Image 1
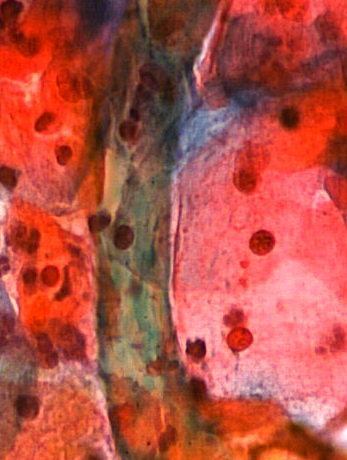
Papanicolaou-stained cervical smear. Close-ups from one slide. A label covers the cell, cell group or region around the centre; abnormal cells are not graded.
Seen here: abnormal cells (epithelial cell abnormality).
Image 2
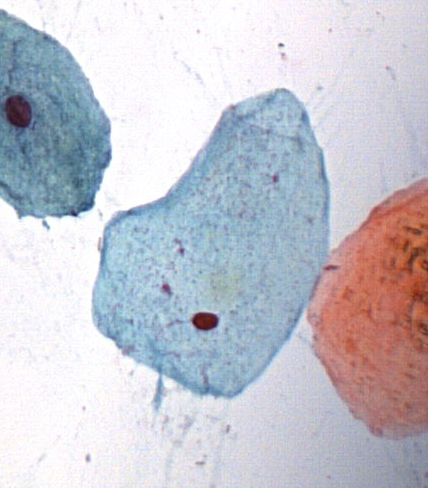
Read as normal cells (NILM).
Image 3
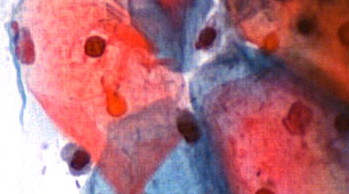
Seen here: normal cells (NILM).
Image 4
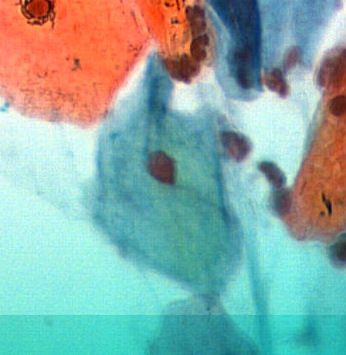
Normal cells (NILM).